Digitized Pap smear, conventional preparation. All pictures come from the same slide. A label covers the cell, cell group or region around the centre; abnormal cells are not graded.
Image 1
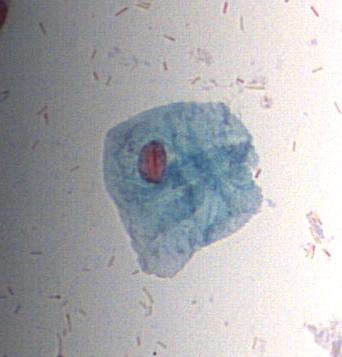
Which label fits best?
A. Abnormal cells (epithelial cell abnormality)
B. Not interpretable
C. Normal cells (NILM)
C. Normal cells (NILM)
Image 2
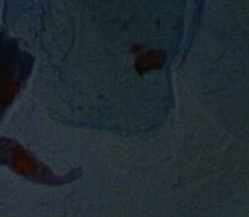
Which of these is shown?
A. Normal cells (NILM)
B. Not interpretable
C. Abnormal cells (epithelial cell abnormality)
B. Not interpretable